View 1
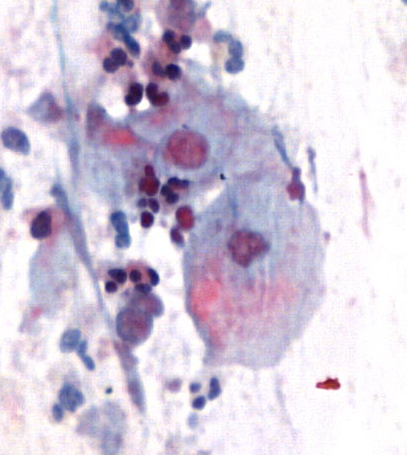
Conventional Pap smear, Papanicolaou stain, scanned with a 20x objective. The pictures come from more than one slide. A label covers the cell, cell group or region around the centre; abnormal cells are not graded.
{"screening_result": "not interpretable"}
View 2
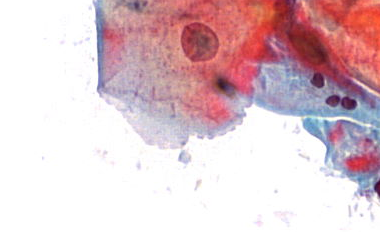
{"screening_result": "normal cells (NILM)"}
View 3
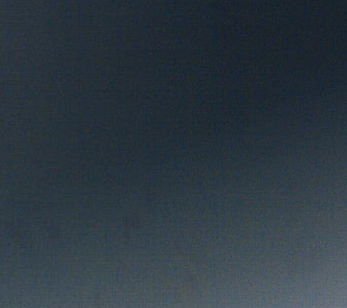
{"screening_result": "not interpretable"}
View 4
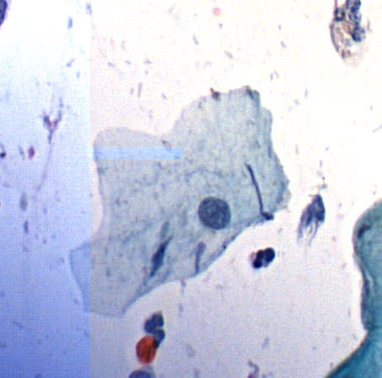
{"screening_result": "normal cells (NILM)"}
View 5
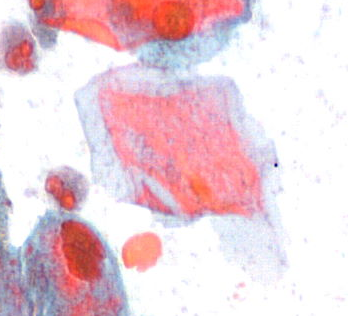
{"screening_result": "not interpretable"}
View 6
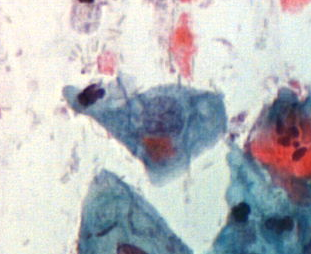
{"screening_result": "abnormal cells (epithelial cell abnormality)"}